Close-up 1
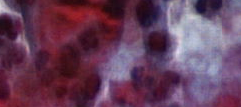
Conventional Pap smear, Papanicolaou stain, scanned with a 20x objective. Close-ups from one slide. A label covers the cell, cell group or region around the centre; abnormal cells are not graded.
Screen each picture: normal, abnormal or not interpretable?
Interpretation: unsuitable for assessment.
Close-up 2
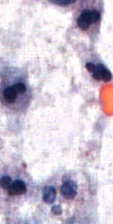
Classified as unsuitable for assessment.
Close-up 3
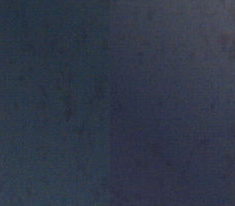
Seen here: unsuitable for assessment.
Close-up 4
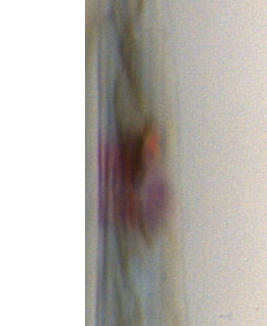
Seen here: unsuitable for assessment.
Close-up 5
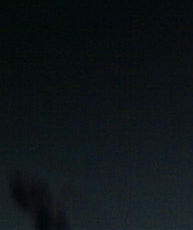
Seen here: unsuitable for assessment.